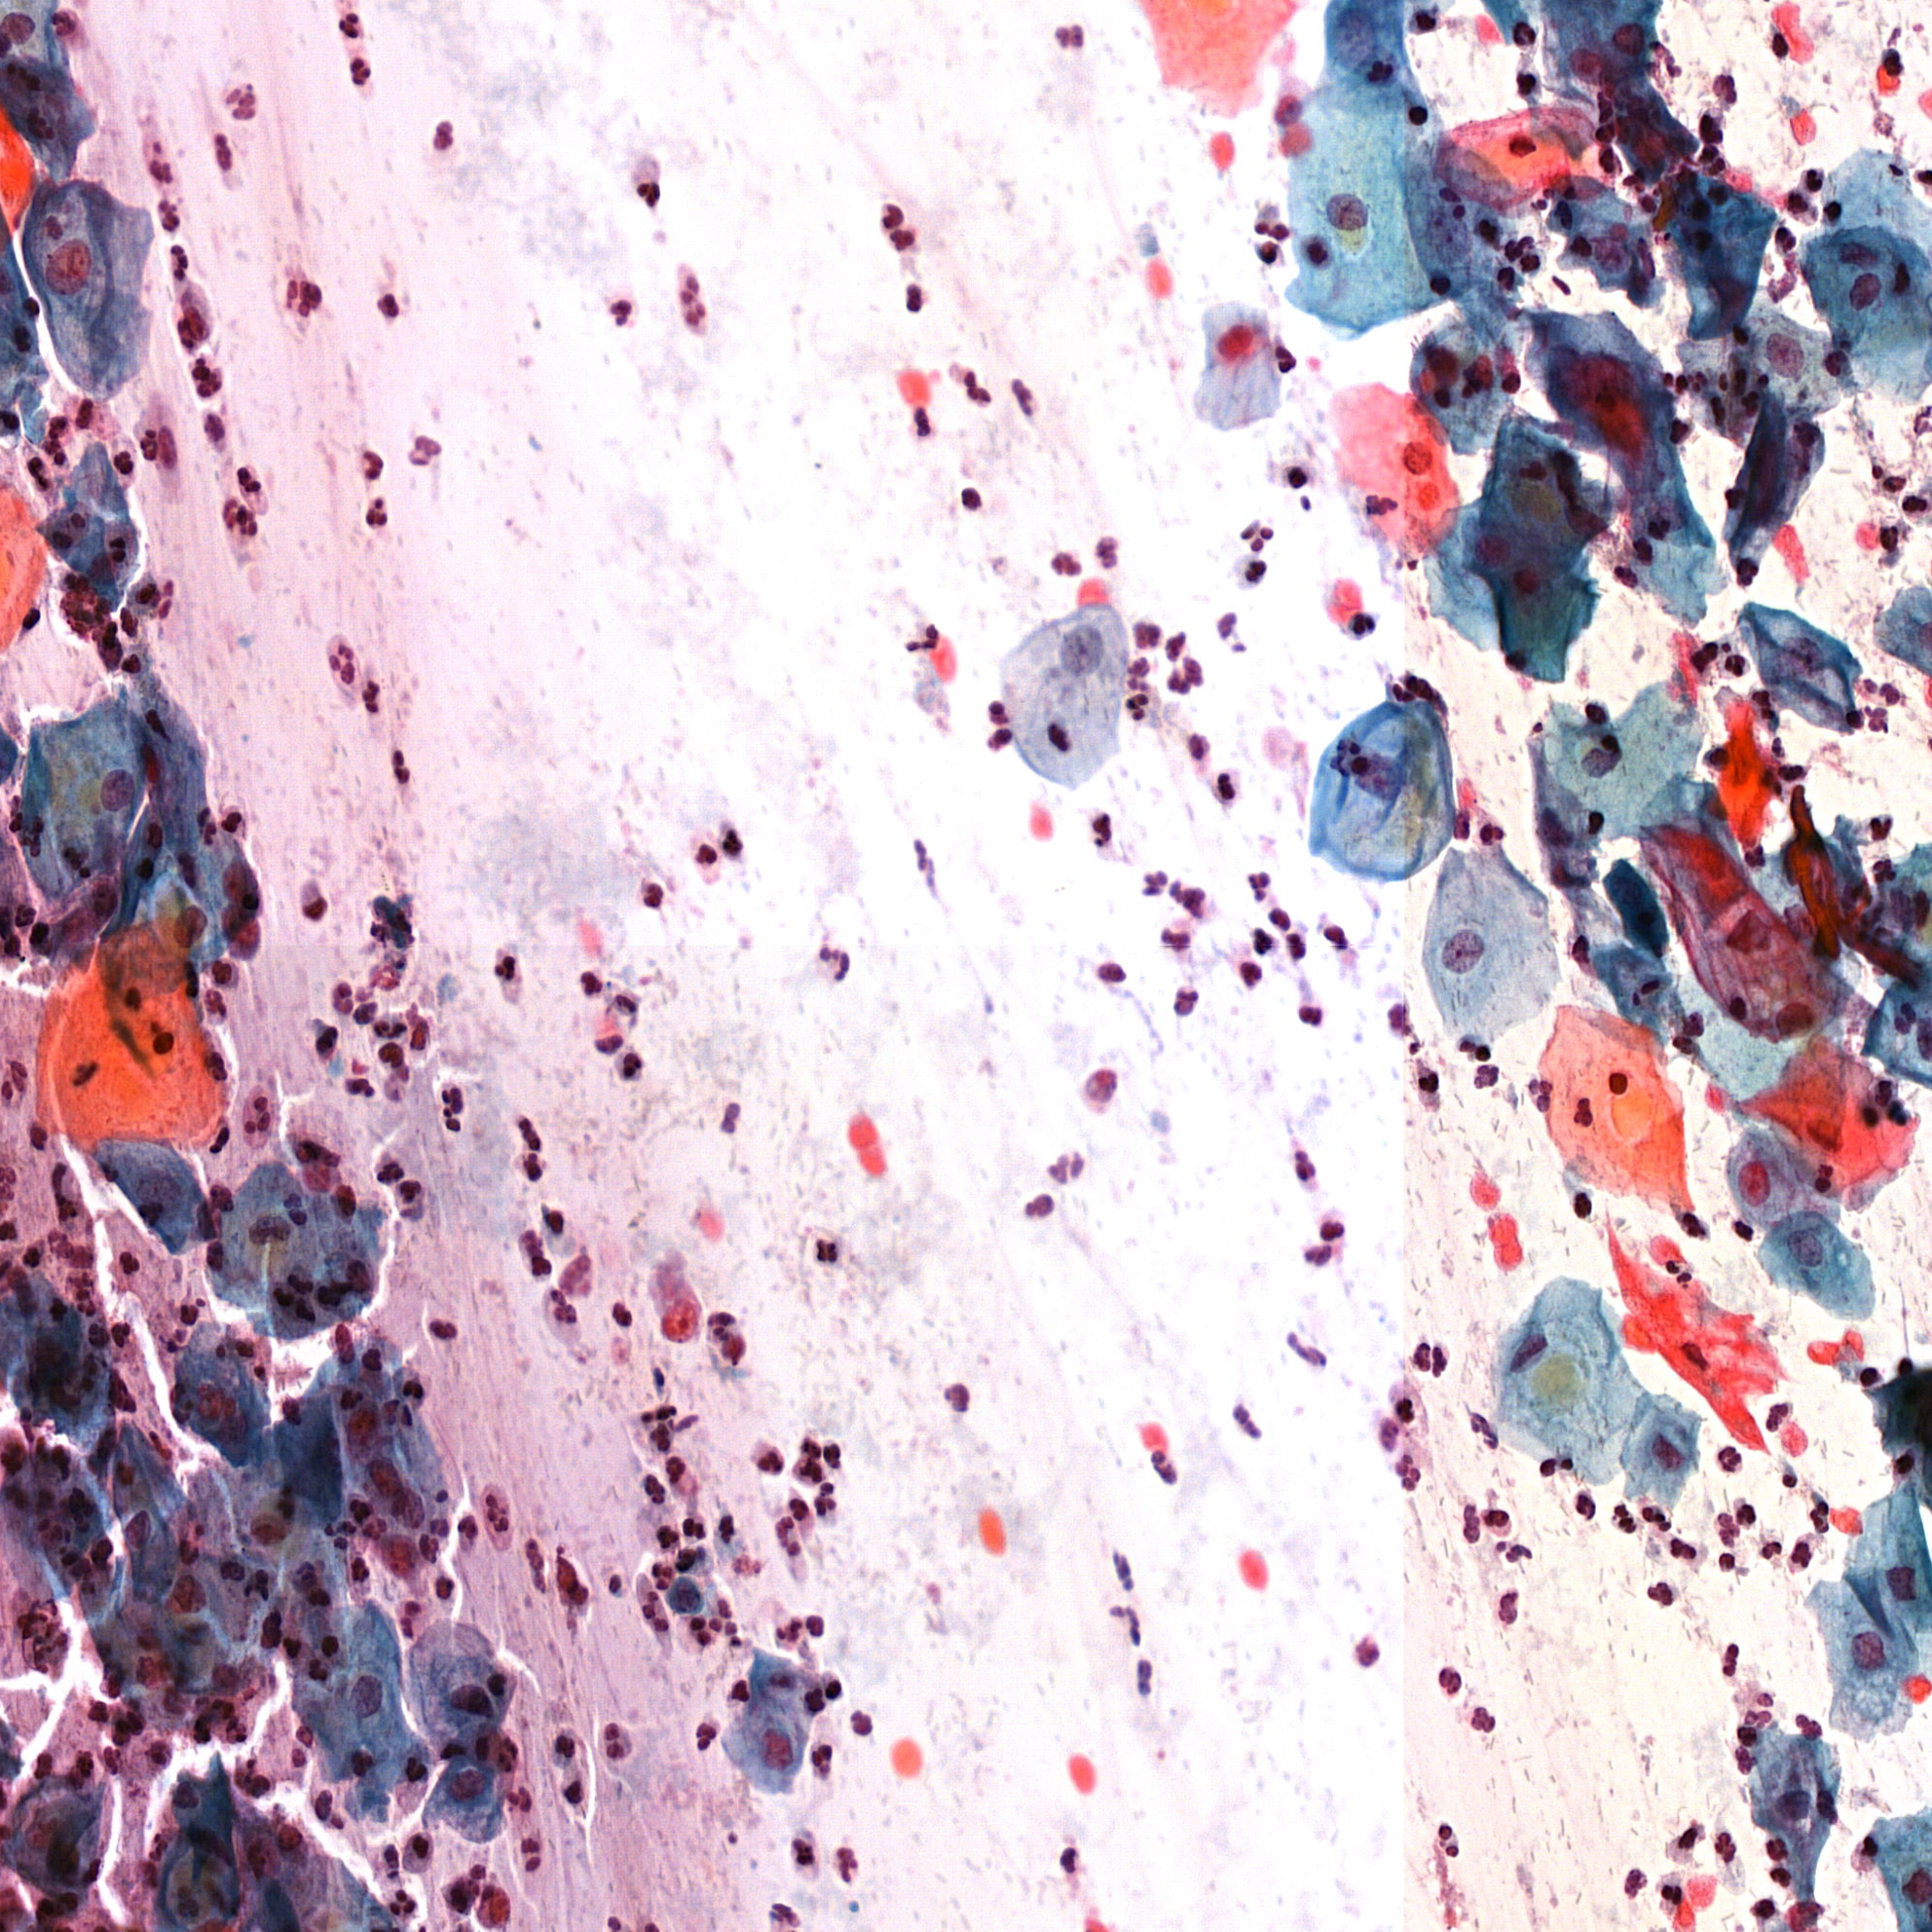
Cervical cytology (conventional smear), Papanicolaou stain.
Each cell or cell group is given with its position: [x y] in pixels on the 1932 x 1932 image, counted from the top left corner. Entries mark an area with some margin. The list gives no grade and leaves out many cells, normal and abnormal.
Epithelial cell abnormality: [1820 666]; [1768 974]
Normal cells (NILM): [1400 208]; [1875 272]; [71 278]; [1515 560]; [1066 695]; [1628 774]; [1388 785]; [1487 943]; [13 1043]; [1806 1226]; [1592 1385]; [1879 1612]